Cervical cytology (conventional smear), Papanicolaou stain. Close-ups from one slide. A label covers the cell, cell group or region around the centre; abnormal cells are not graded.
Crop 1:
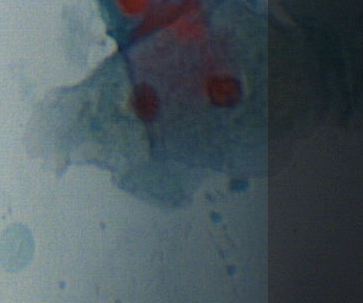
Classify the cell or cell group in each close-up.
No epithelial abnormality (NILM).
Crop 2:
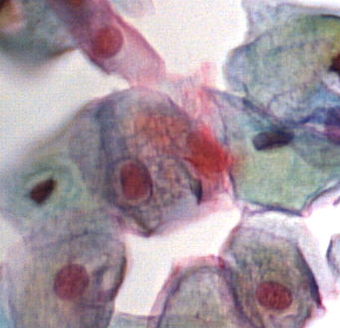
Read as no epithelial abnormality (NILM).
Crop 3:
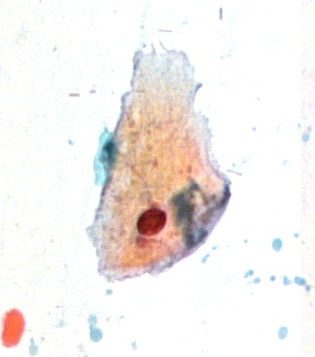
Read as no epithelial abnormality (NILM).
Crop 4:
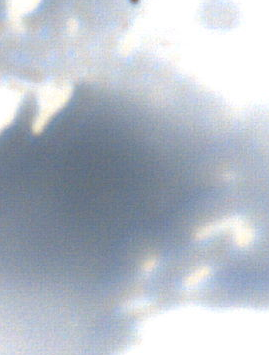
Not interpretable.
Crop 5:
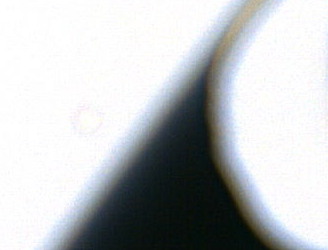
Interpretation: not interpretable.